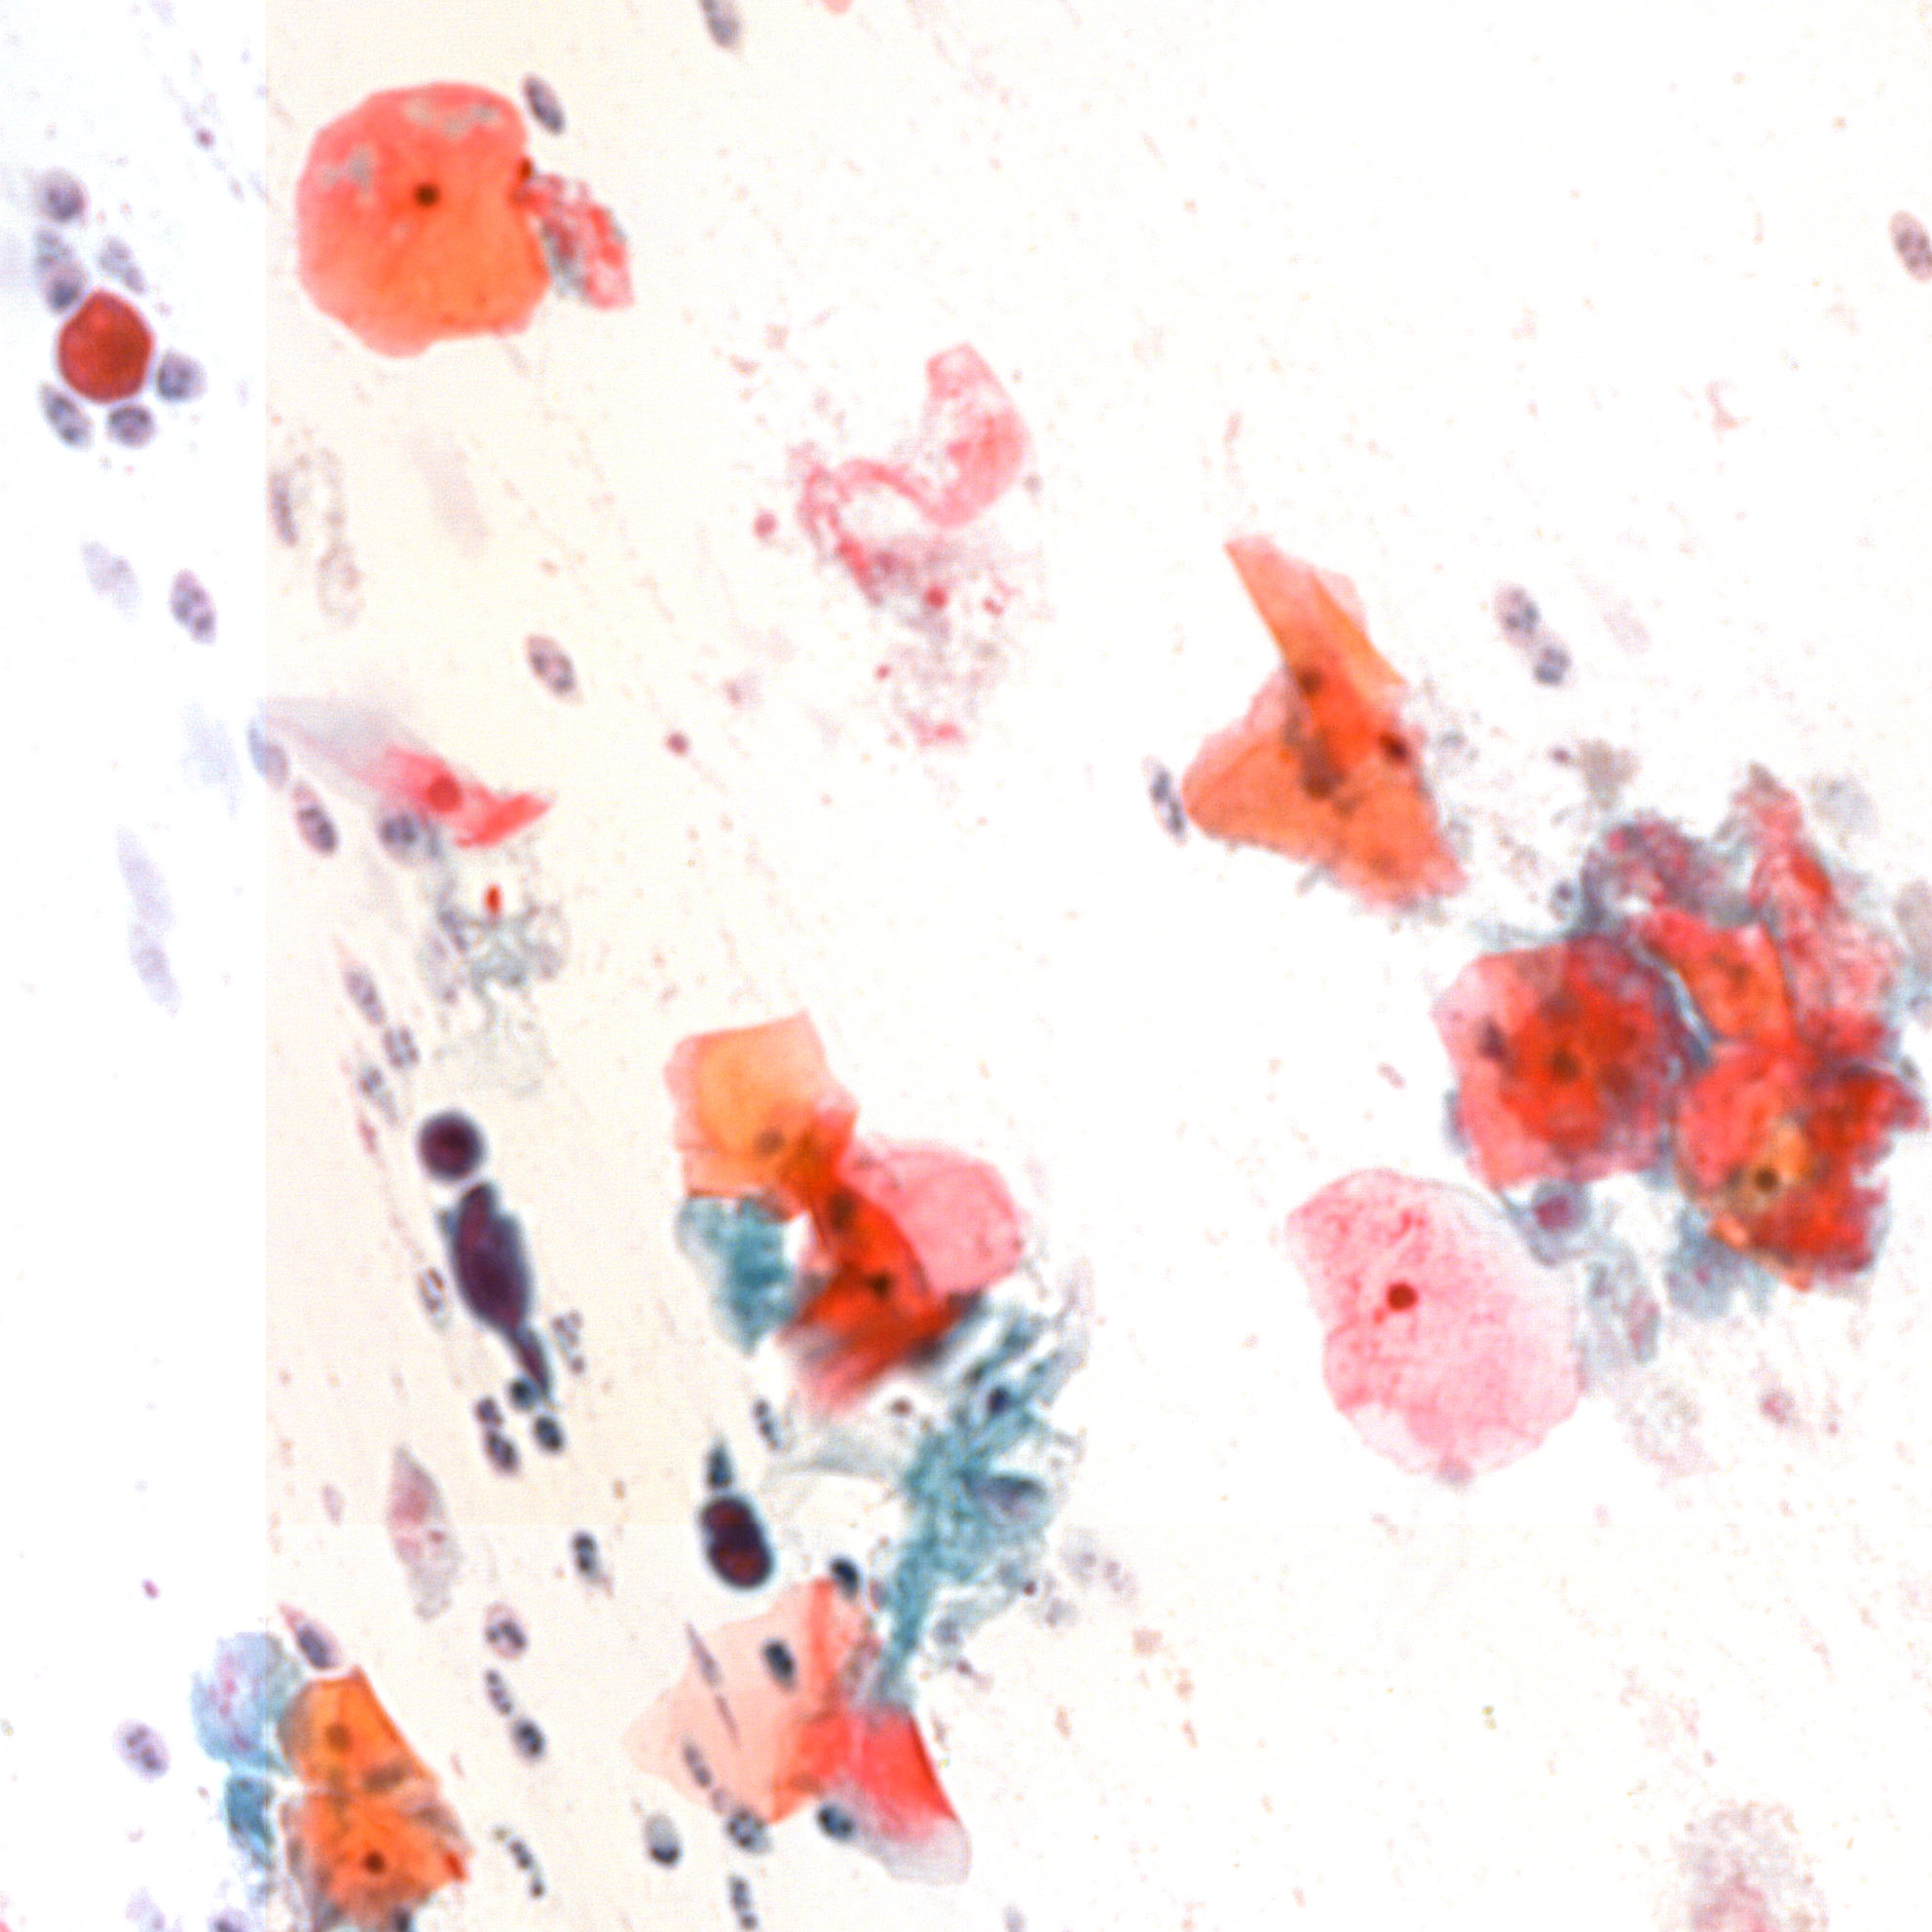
Cervical cytology (conventional smear), Papanicolaou stain.
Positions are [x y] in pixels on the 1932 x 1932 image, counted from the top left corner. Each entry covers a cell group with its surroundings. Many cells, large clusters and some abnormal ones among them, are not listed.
Normal cells (NILM) at [436 226]
Epithelial cell abnormality at [91 348]
Epithelial cell abnormality at [974 421]
Epithelial cell abnormality at [849 513]
Epithelial cell abnormality at [1434 1325]
Epithelial cell abnormality at [979 1498]
Epithelial cell abnormality at [838 1712]